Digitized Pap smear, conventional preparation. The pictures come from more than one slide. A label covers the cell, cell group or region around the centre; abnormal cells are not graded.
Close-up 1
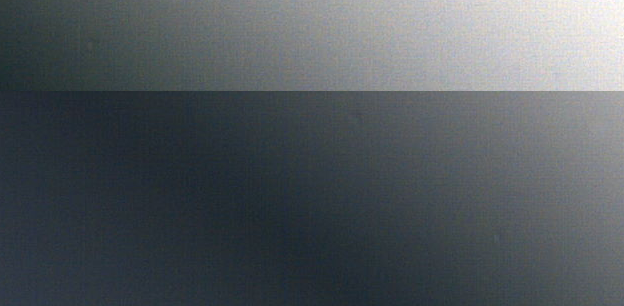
Seen here: unsuitable for assessment.
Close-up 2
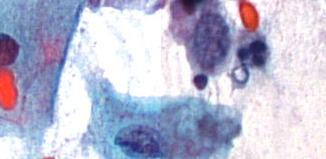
Classified as abnormal epithelial cells.
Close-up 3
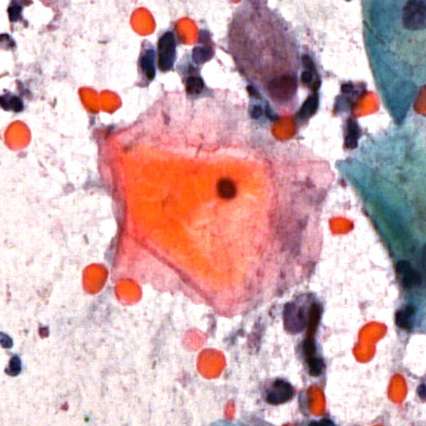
Read as normal cells (NILM).
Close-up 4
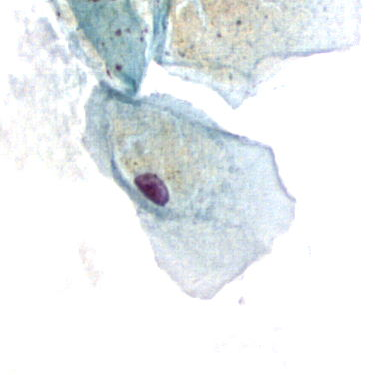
Normal cells (NILM).